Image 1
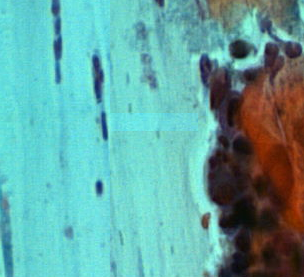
Conventional Pap smear, Papanicolaou stain, scanned with a 20x objective.
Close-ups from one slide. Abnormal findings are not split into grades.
Screening result: unsuitable for assessment
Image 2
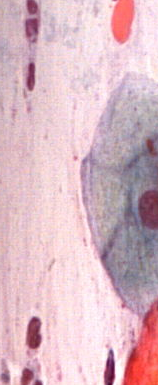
Screening result: unsuitable for assessment
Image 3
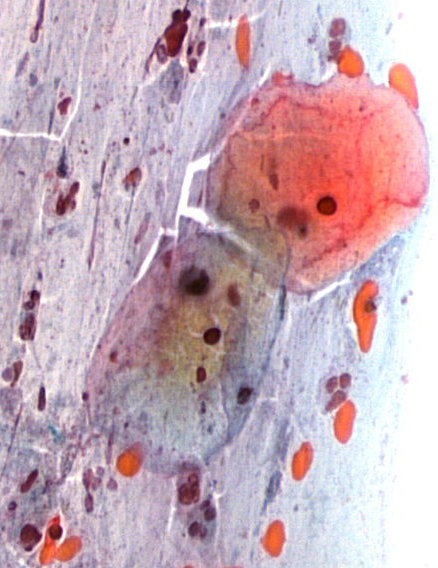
Screening result: no epithelial abnormality (NILM)
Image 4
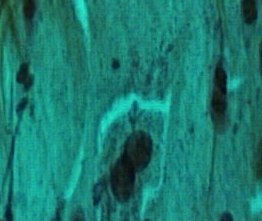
Screening result: unsuitable for assessment
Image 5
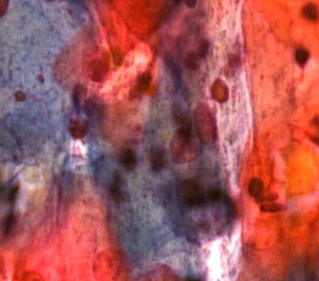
Screening result: unsuitable for assessment